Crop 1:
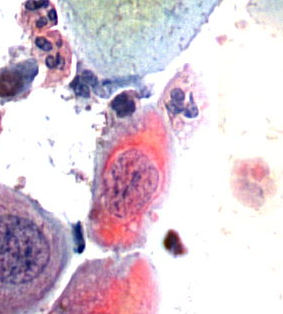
Digitized Pap smear, conventional preparation.
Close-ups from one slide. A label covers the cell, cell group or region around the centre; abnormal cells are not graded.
Seen here: abnormal epithelial cells.
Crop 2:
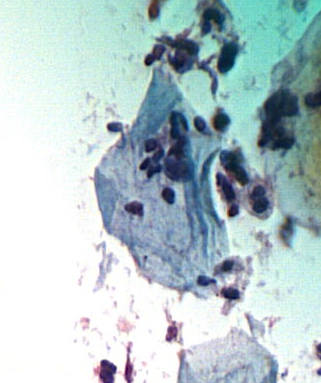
Classified as normal, NILM.
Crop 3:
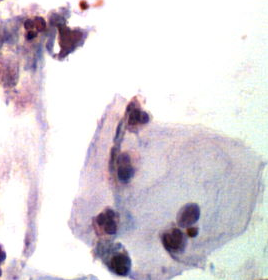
Interpretation: normal, NILM.
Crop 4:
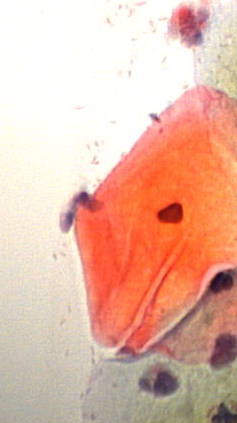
Classified as normal, NILM.
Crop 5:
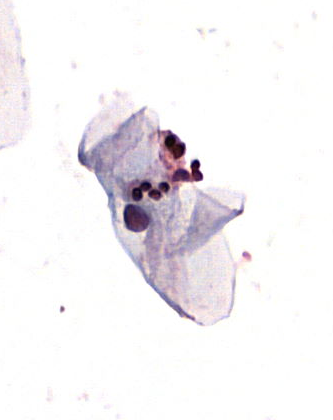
Normal, NILM.